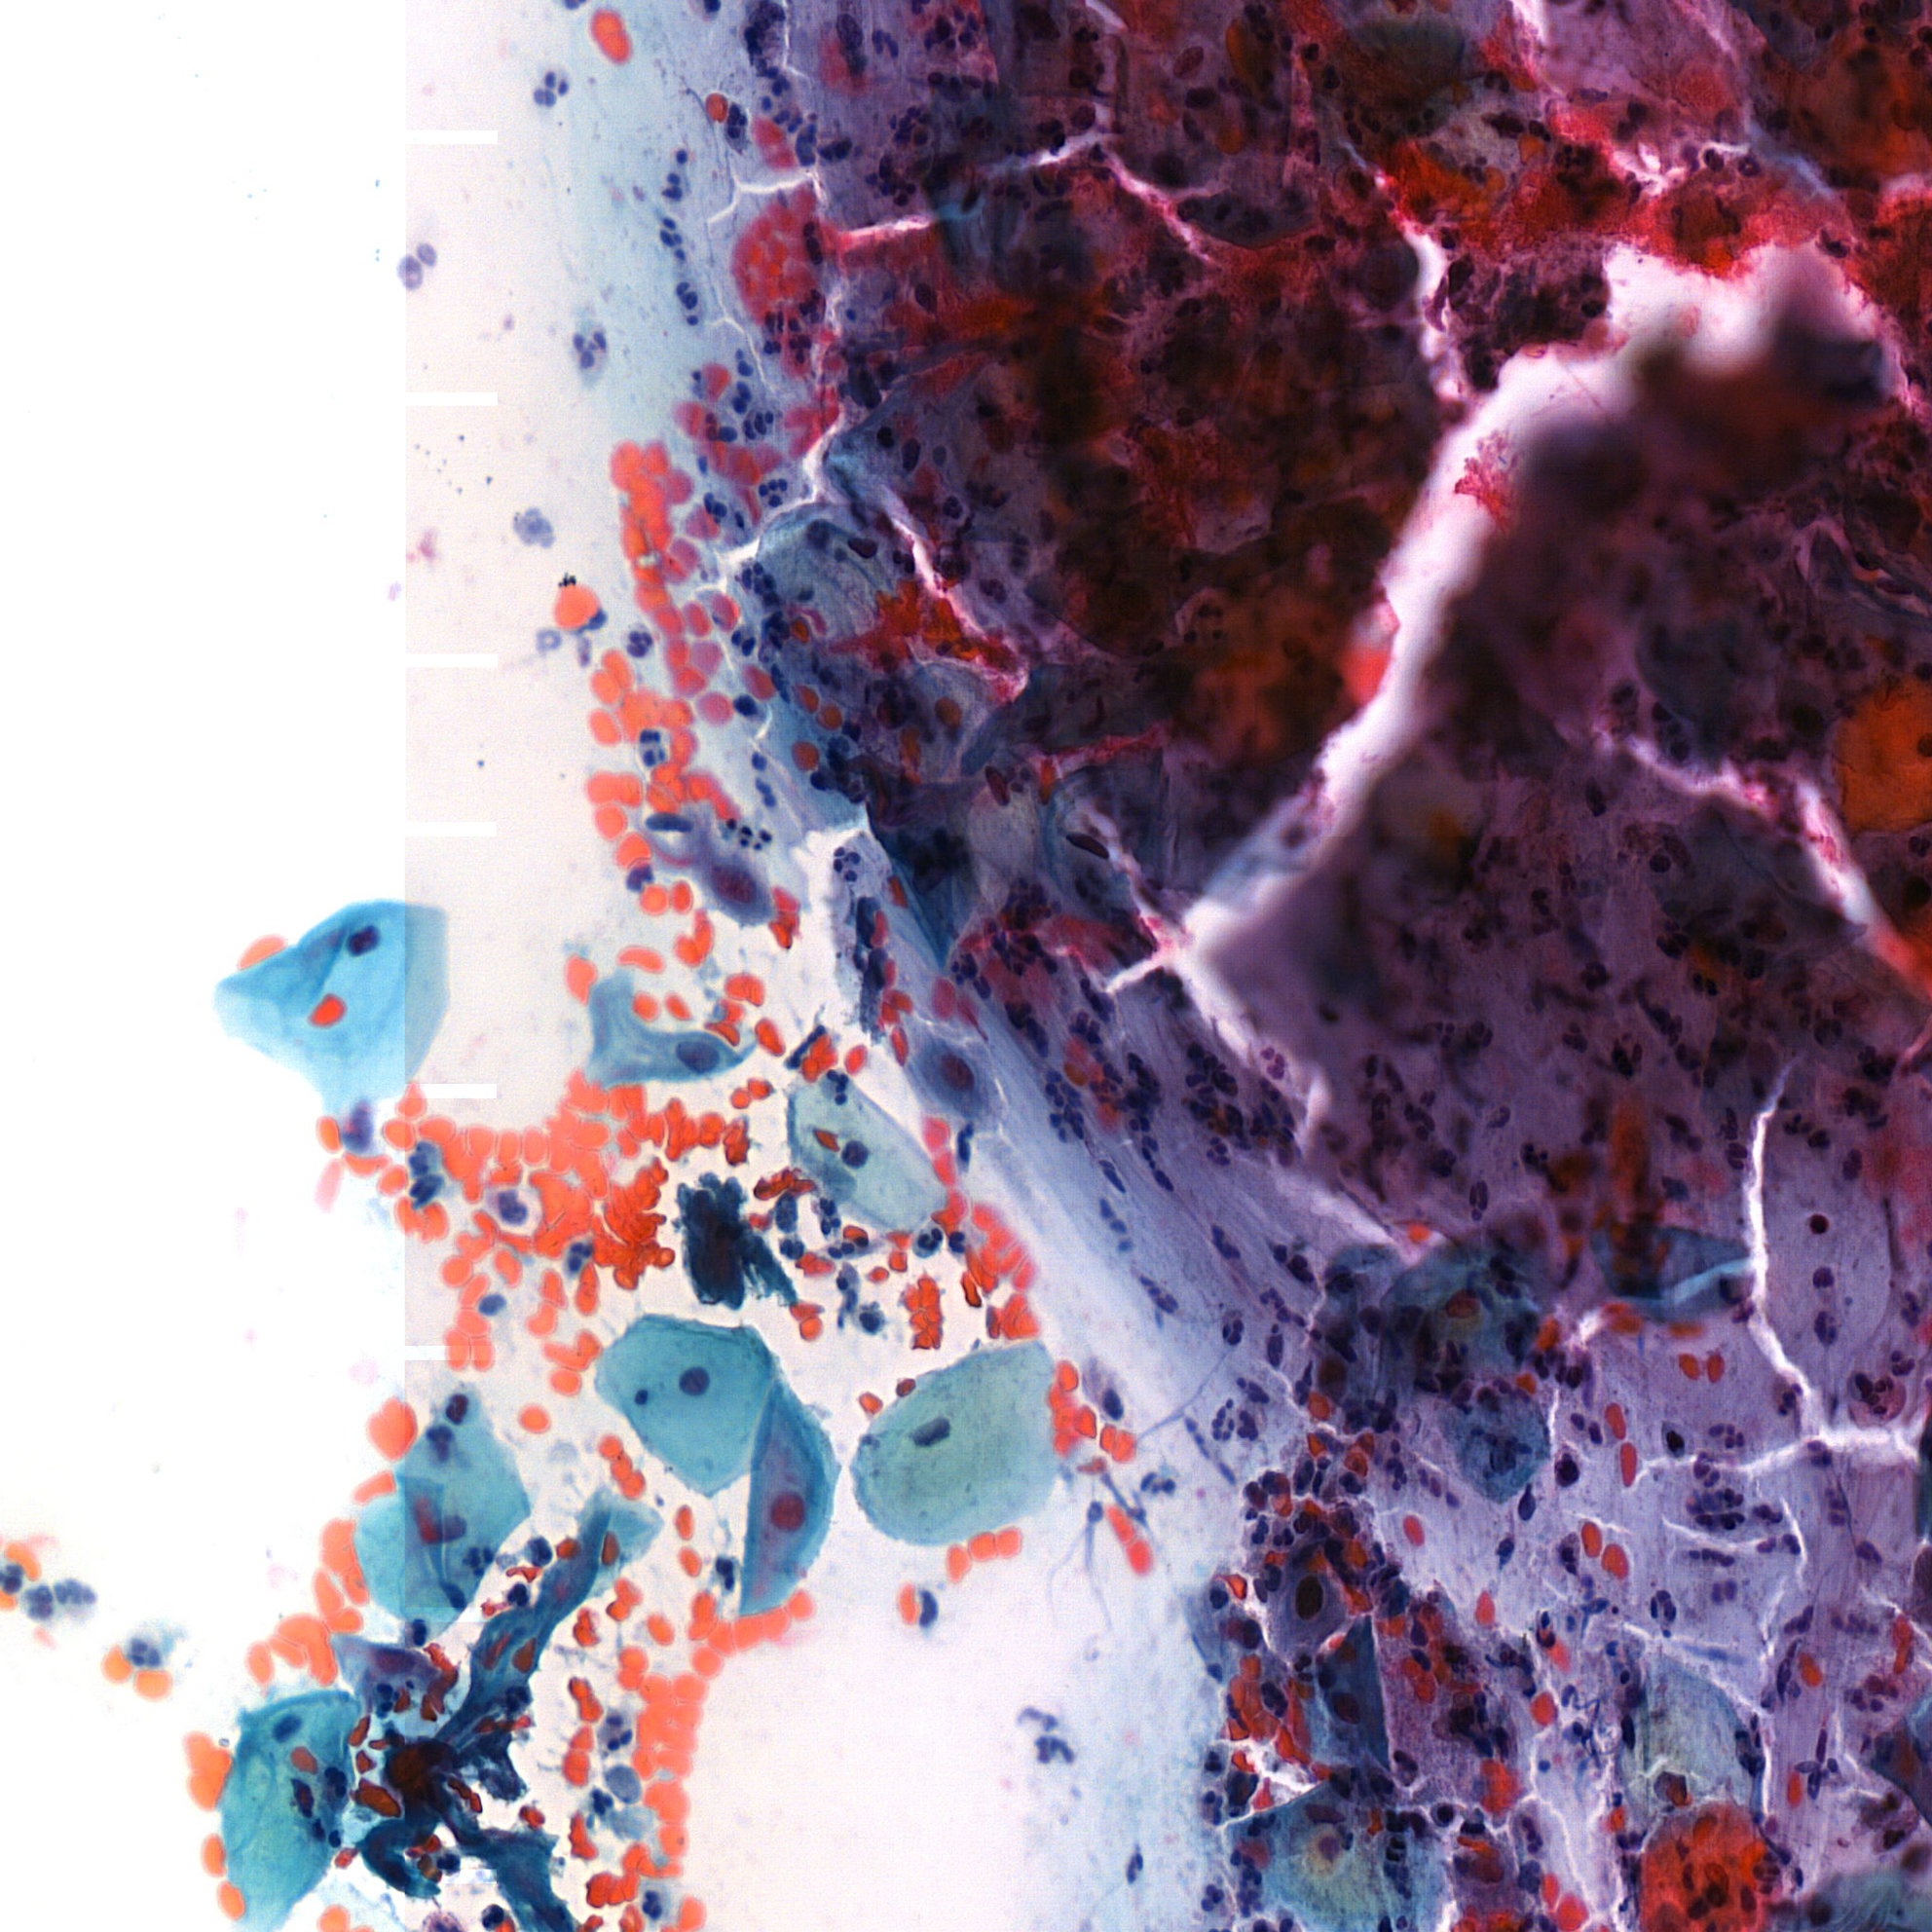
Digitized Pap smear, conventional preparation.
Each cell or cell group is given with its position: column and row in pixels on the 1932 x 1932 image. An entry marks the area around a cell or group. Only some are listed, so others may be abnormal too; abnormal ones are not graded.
- column 324, row 1002: normal, NILM
- column 717, row 1447: normal, NILM
- column 955, row 1448: normal, NILM
- column 439, row 1512: normal, NILM
- column 1230, row 1643: abnormal cells (epithelial cell abnormality)